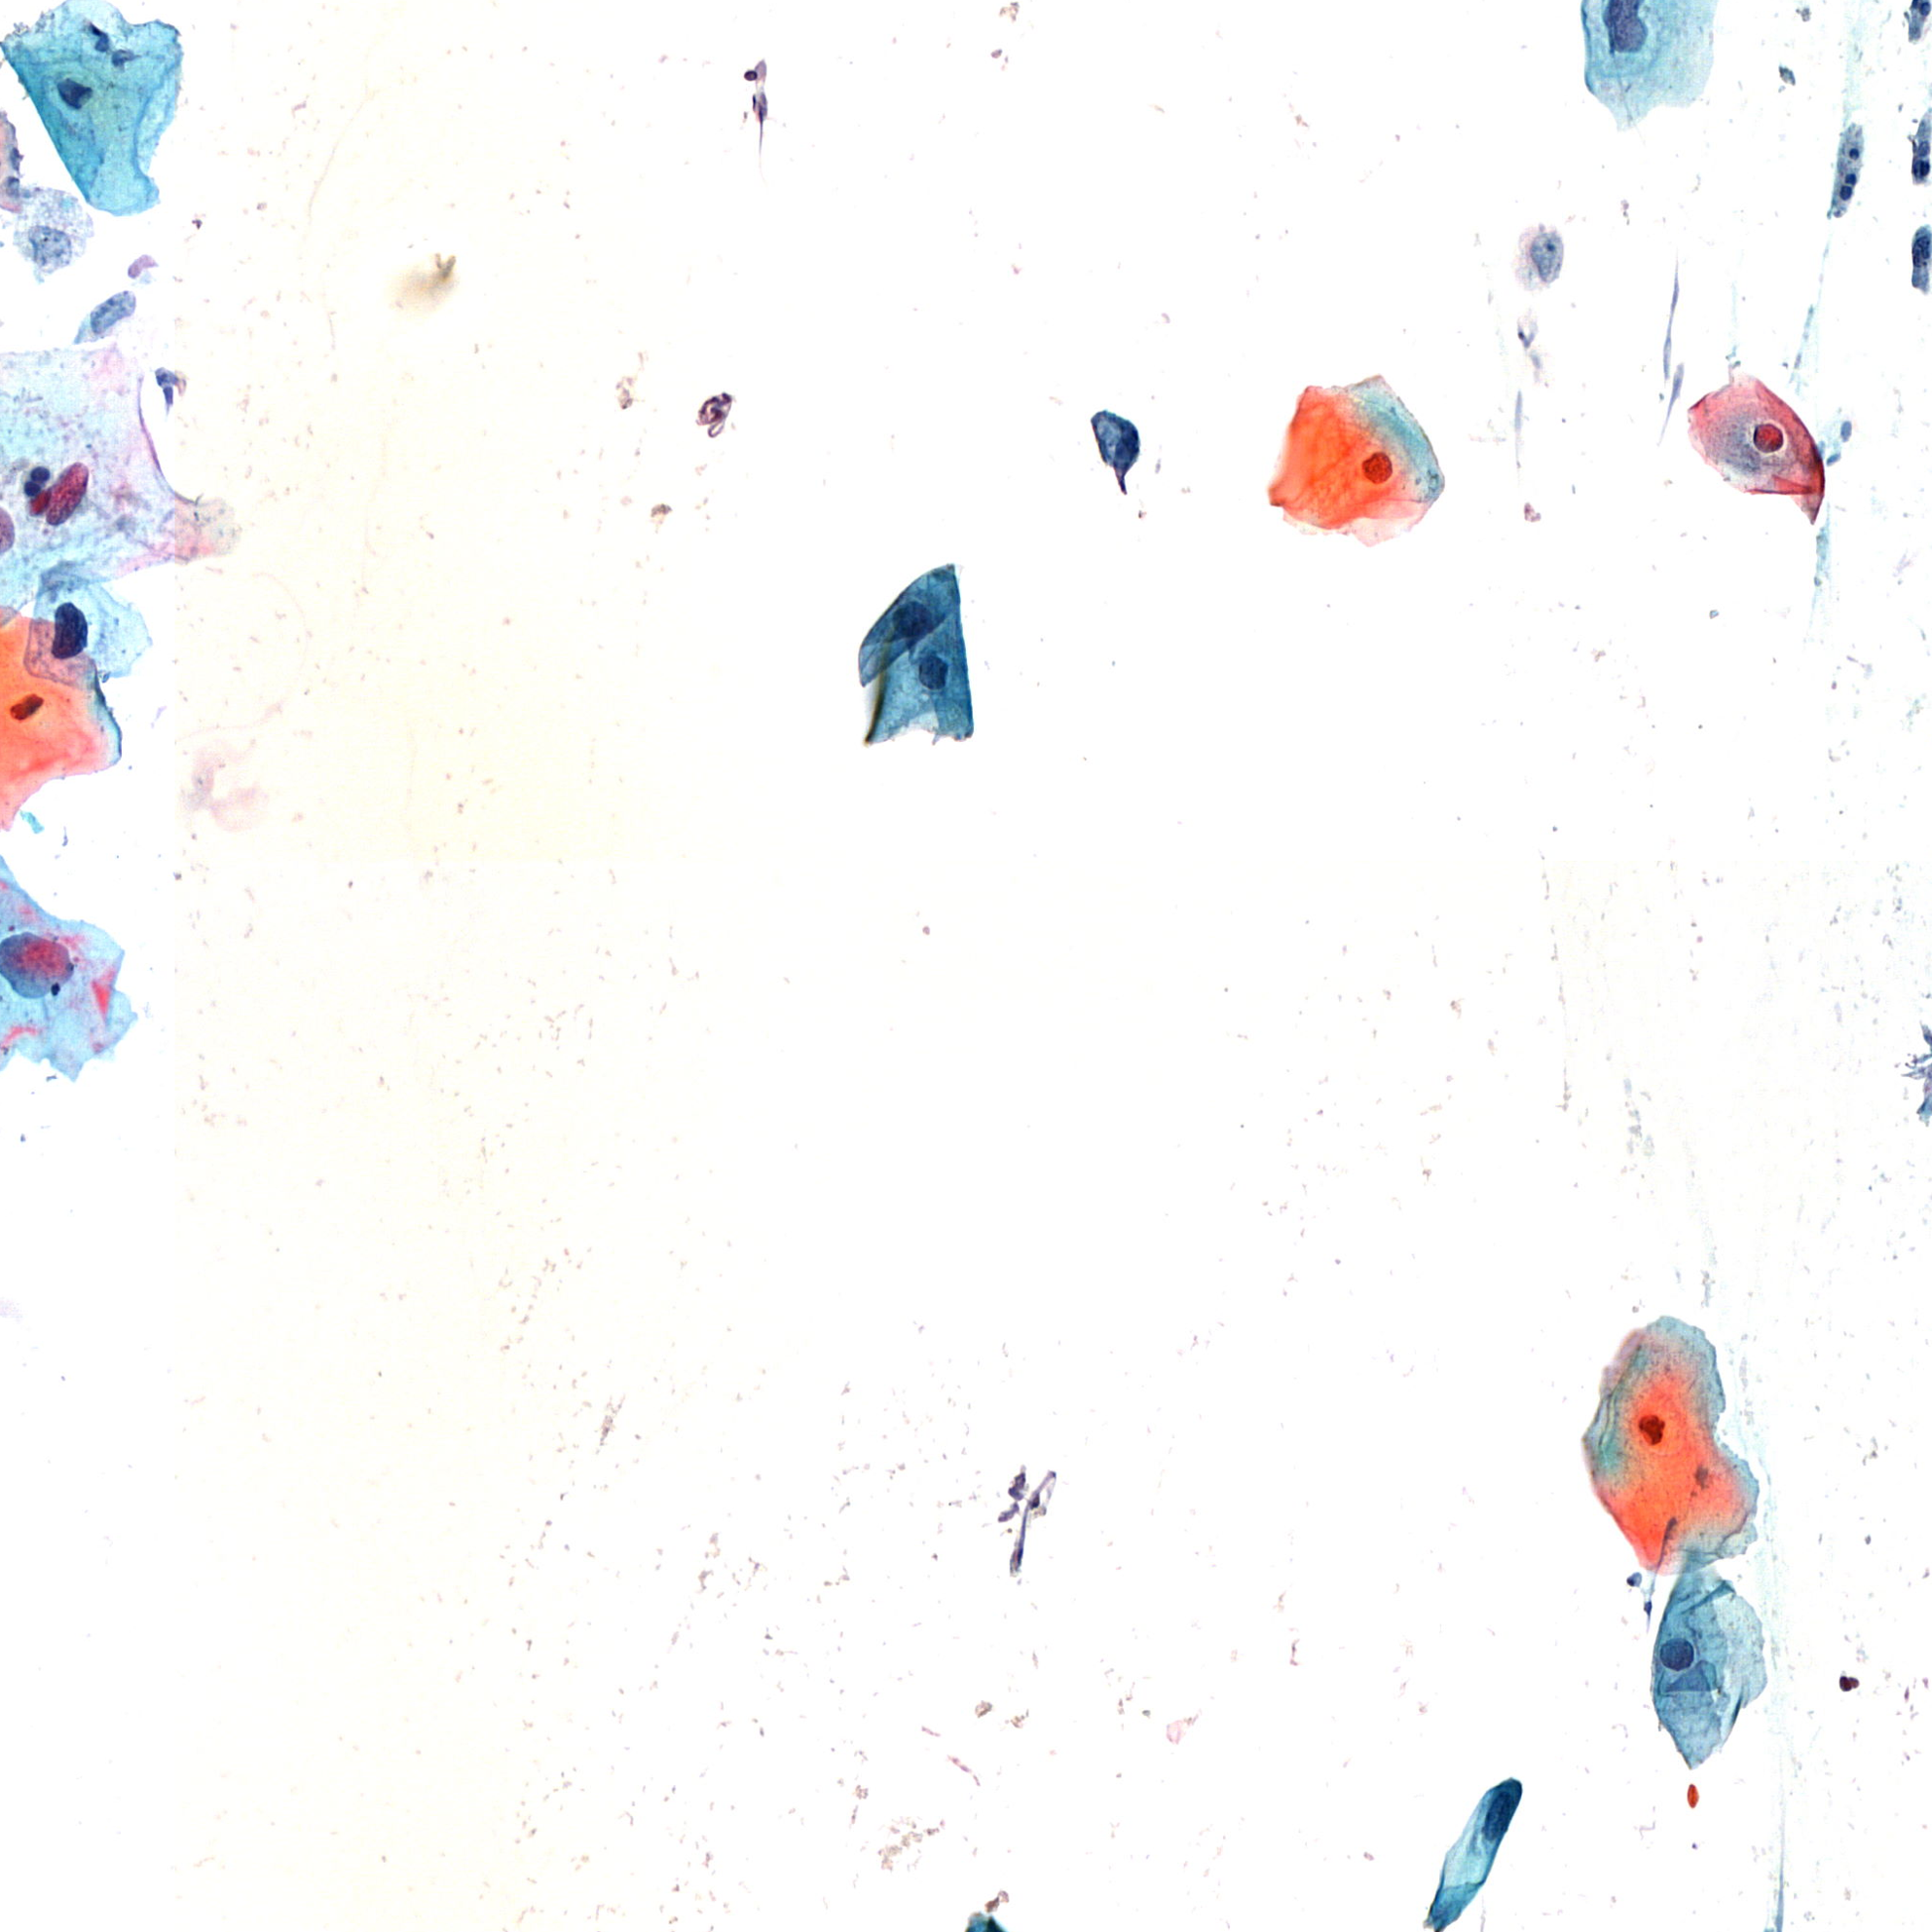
Papanicolaou-stained cervical smear.
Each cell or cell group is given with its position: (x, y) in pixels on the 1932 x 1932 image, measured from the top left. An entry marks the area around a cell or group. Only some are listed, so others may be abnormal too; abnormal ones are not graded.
- (1653, 56): epithelial cell abnormality
- (108, 139): normal, NILM
- (1758, 445): normal, NILM
- (1346, 464): normal, NILM
- (916, 664): normal, NILM
- (50, 711): epithelial cell abnormality
- (60, 994): epithelial cell abnormality
- (1667, 1444): normal, NILM
- (1710, 1669): normal, NILM